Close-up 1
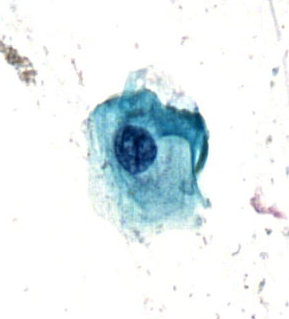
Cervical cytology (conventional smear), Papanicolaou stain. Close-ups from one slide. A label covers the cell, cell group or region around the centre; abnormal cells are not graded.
Screening result: abnormal cells (epithelial cell abnormality)
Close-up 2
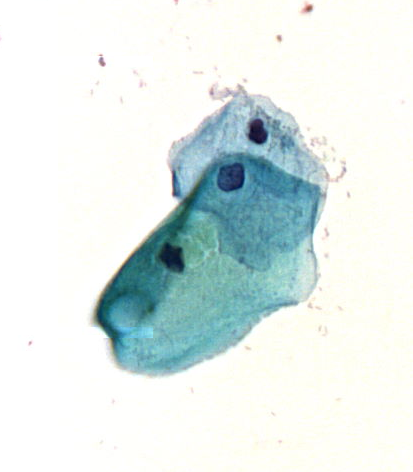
Screening result: normal cells (NILM)